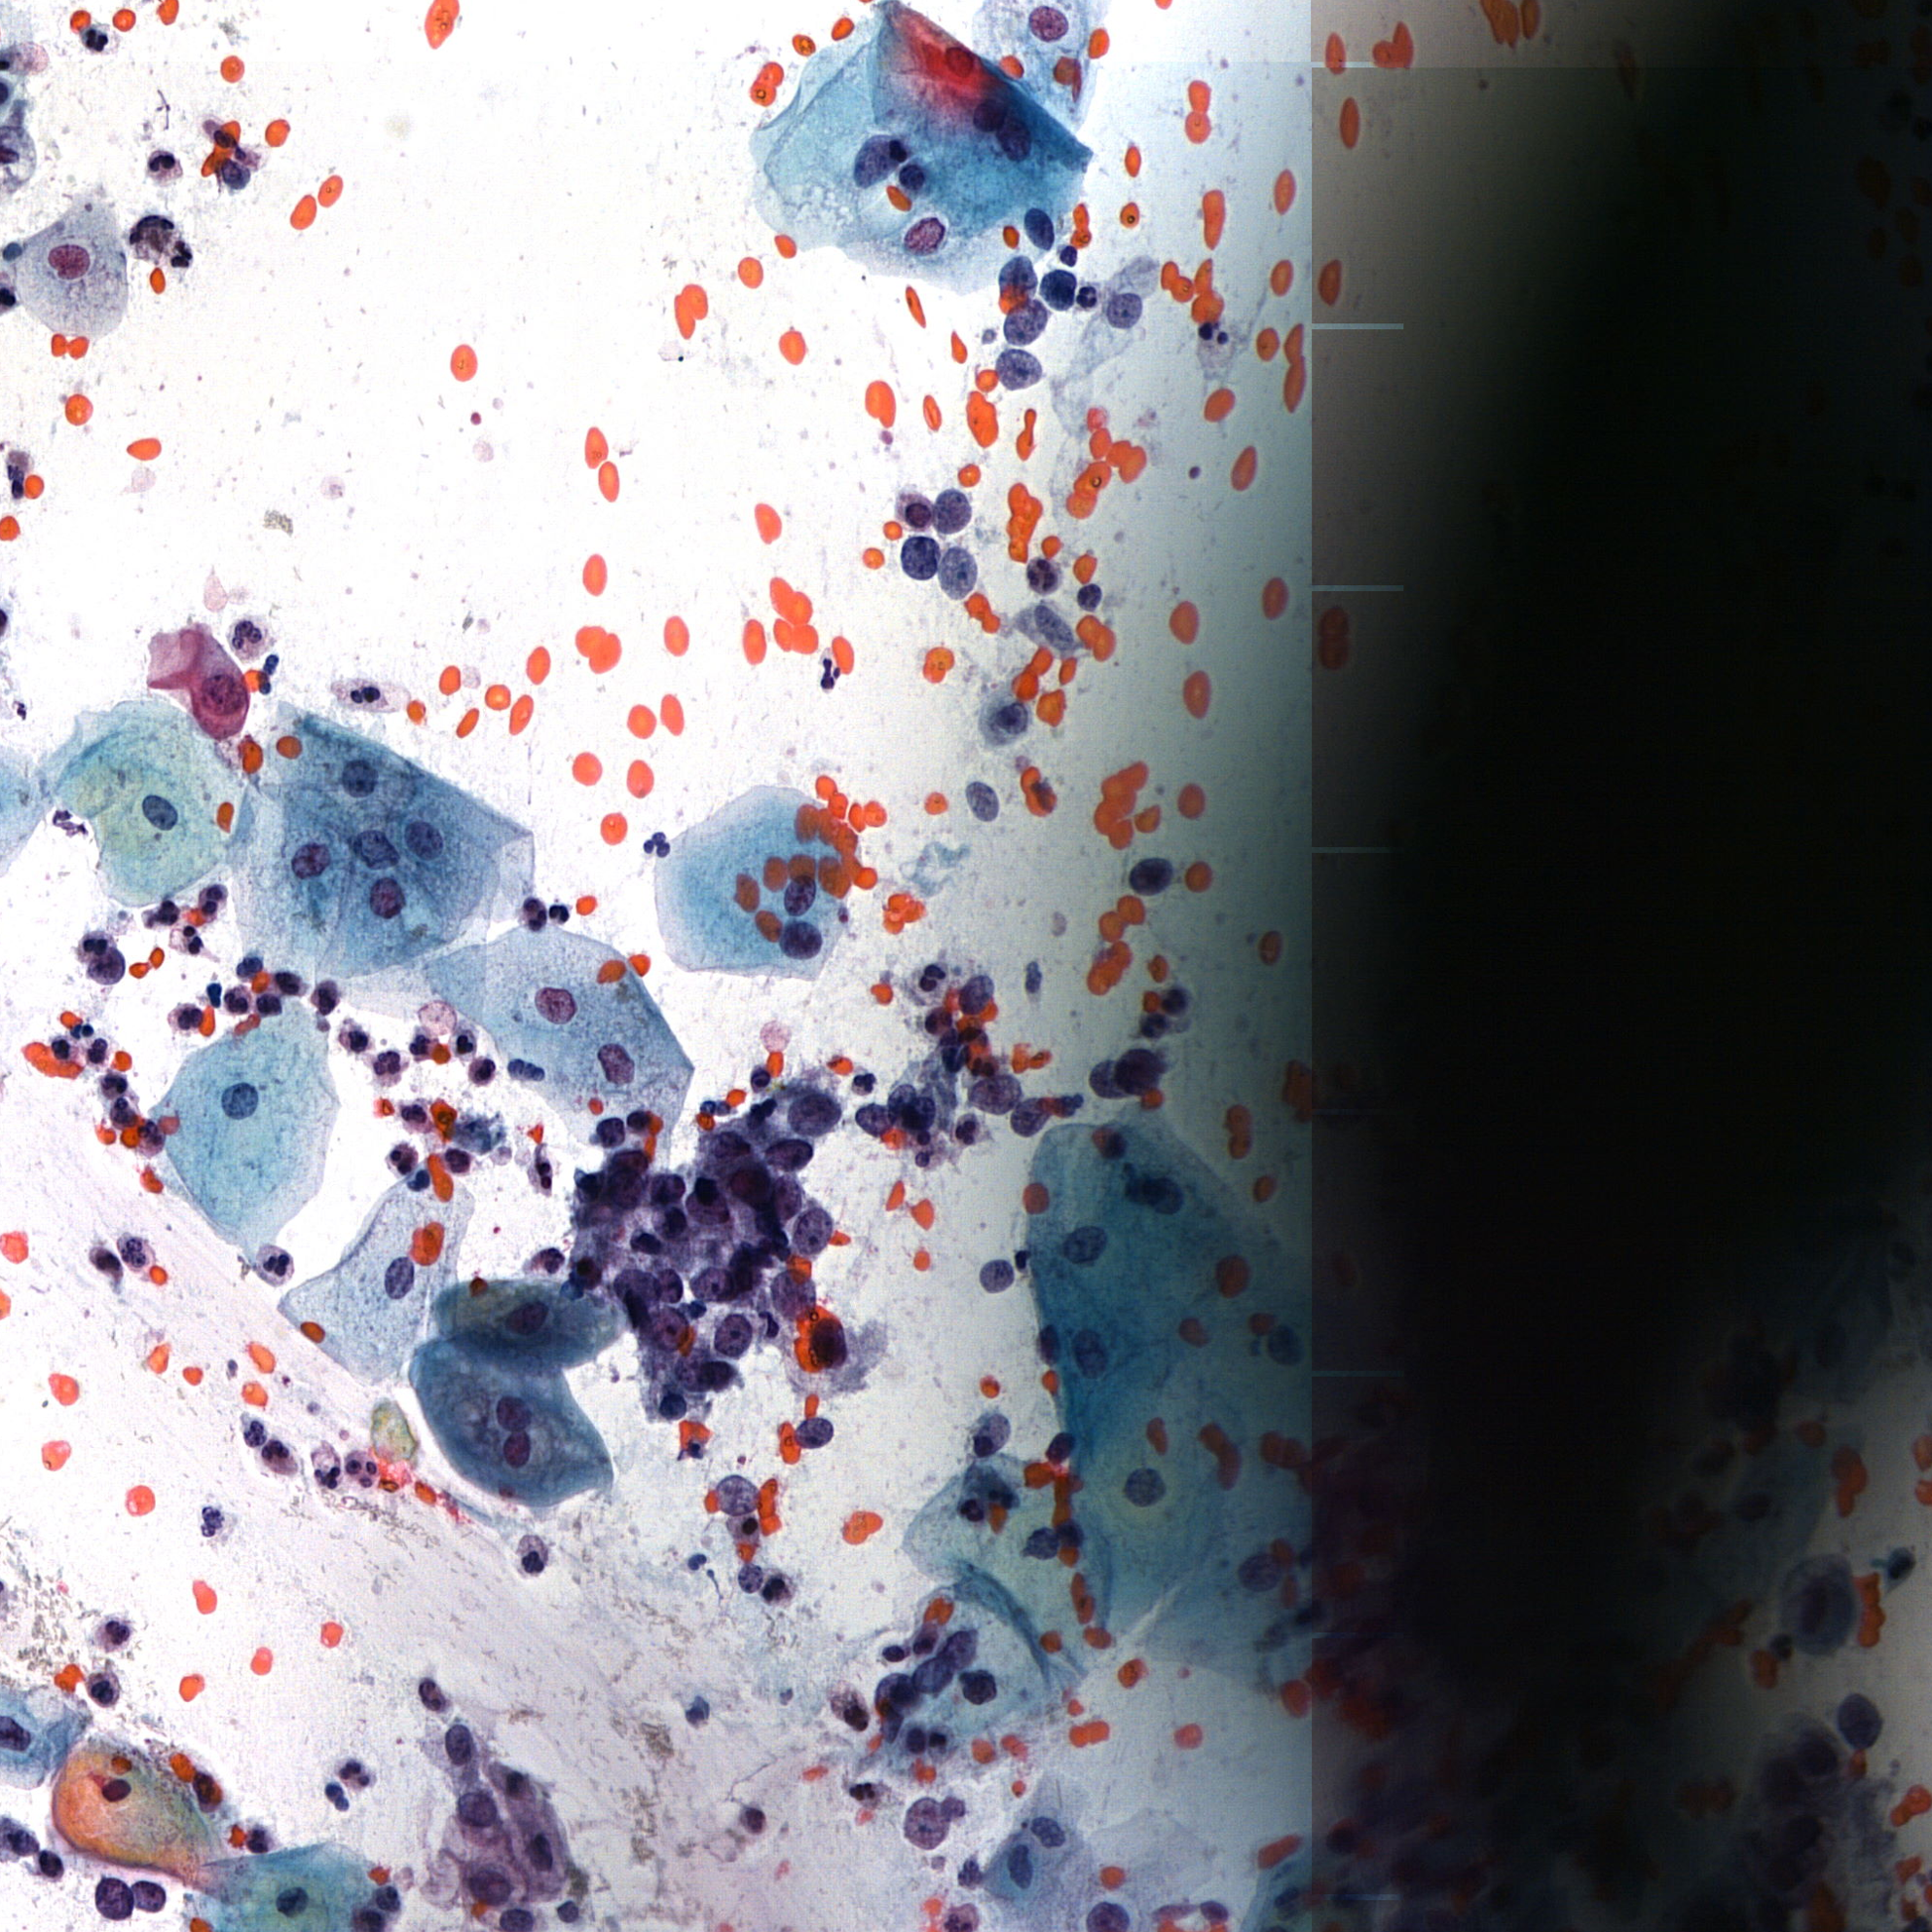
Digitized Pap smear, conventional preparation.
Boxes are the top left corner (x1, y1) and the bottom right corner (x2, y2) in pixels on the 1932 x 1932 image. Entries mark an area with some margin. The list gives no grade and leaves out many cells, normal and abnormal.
Epithelial cell abnormality at x1=489, y1=1099, x2=721, y2=1312